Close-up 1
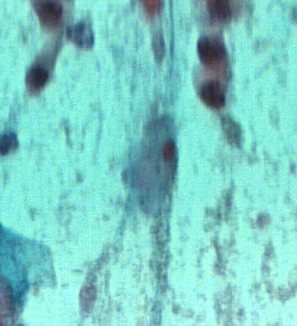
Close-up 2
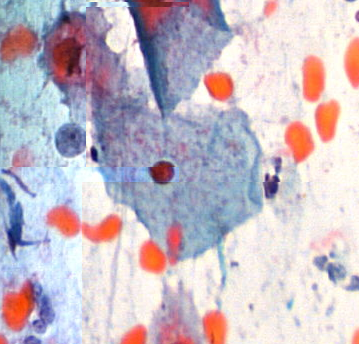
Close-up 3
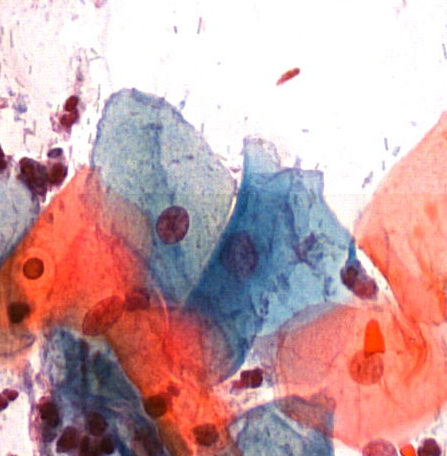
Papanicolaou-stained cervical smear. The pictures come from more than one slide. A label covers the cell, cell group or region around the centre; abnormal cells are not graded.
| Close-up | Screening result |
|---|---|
| 1 | unsuitable for assessment |
| 2 | normal, NILM |
| 3 | normal, NILM |